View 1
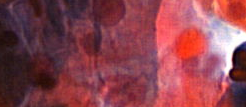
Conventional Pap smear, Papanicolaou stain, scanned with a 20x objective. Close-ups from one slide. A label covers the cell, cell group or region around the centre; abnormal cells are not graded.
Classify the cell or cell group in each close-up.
Seen here: not interpretable.
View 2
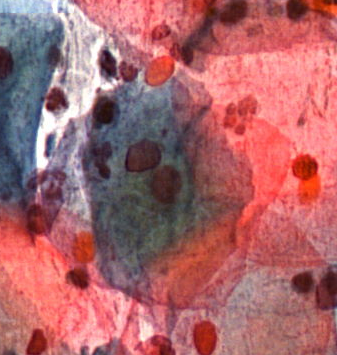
Classified as no epithelial abnormality (NILM).
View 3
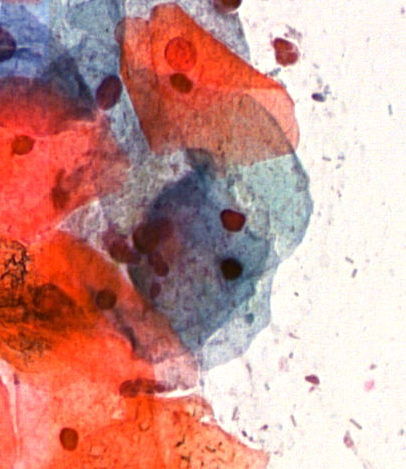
Interpretation: no epithelial abnormality (NILM).